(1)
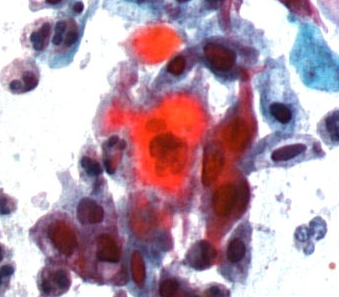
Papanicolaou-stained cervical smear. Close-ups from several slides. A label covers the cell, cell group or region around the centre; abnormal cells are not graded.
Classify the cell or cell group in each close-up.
Read as abnormal epithelial cells.
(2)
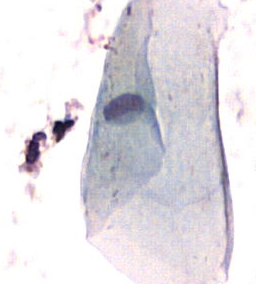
Seen here: normal cells (NILM).
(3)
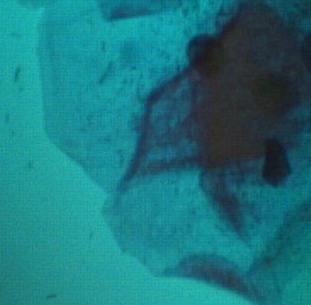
Seen here: not interpretable.